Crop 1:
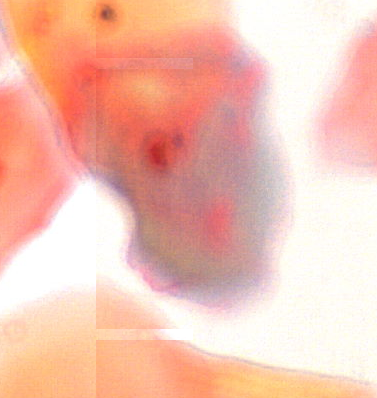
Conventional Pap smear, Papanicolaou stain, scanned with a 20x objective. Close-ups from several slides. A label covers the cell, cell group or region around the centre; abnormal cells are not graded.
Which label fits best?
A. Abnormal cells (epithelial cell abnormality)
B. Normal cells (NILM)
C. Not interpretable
C. Not interpretable
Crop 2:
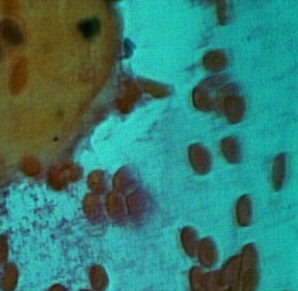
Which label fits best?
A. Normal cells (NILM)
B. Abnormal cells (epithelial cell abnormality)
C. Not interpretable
C. Not interpretable
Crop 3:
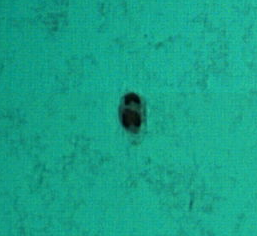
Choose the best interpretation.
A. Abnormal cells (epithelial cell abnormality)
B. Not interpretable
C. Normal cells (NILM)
B. Not interpretable